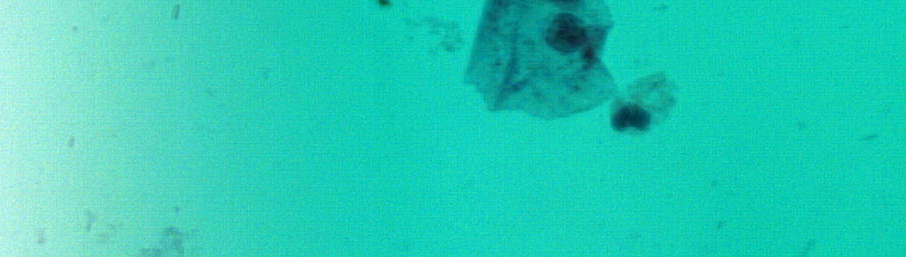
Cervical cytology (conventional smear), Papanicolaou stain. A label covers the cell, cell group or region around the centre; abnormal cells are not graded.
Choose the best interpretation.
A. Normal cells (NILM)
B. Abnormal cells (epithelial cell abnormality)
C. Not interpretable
C. Not interpretable